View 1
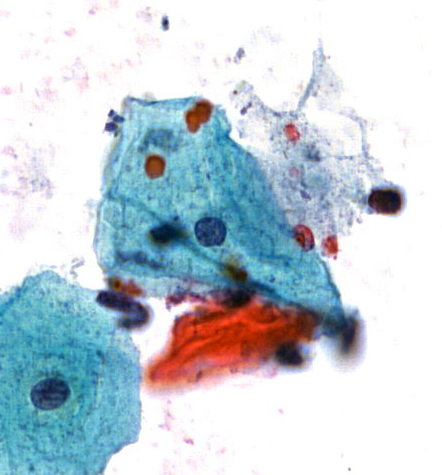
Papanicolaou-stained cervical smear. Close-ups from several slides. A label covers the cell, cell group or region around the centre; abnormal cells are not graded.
Interpretation: normal, NILM.
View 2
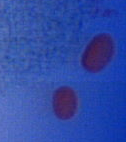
Interpretation: not interpretable.
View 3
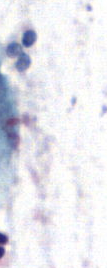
Not interpretable.
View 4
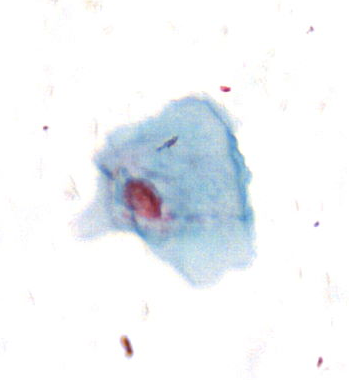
Normal, NILM.
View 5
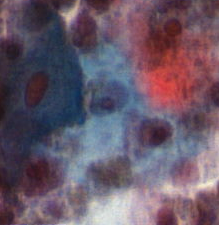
Not interpretable.
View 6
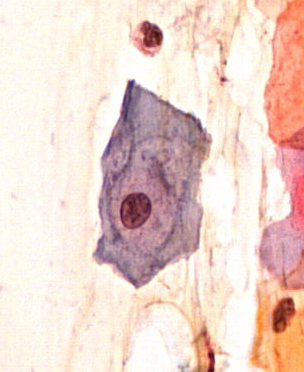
Interpretation: normal, NILM.